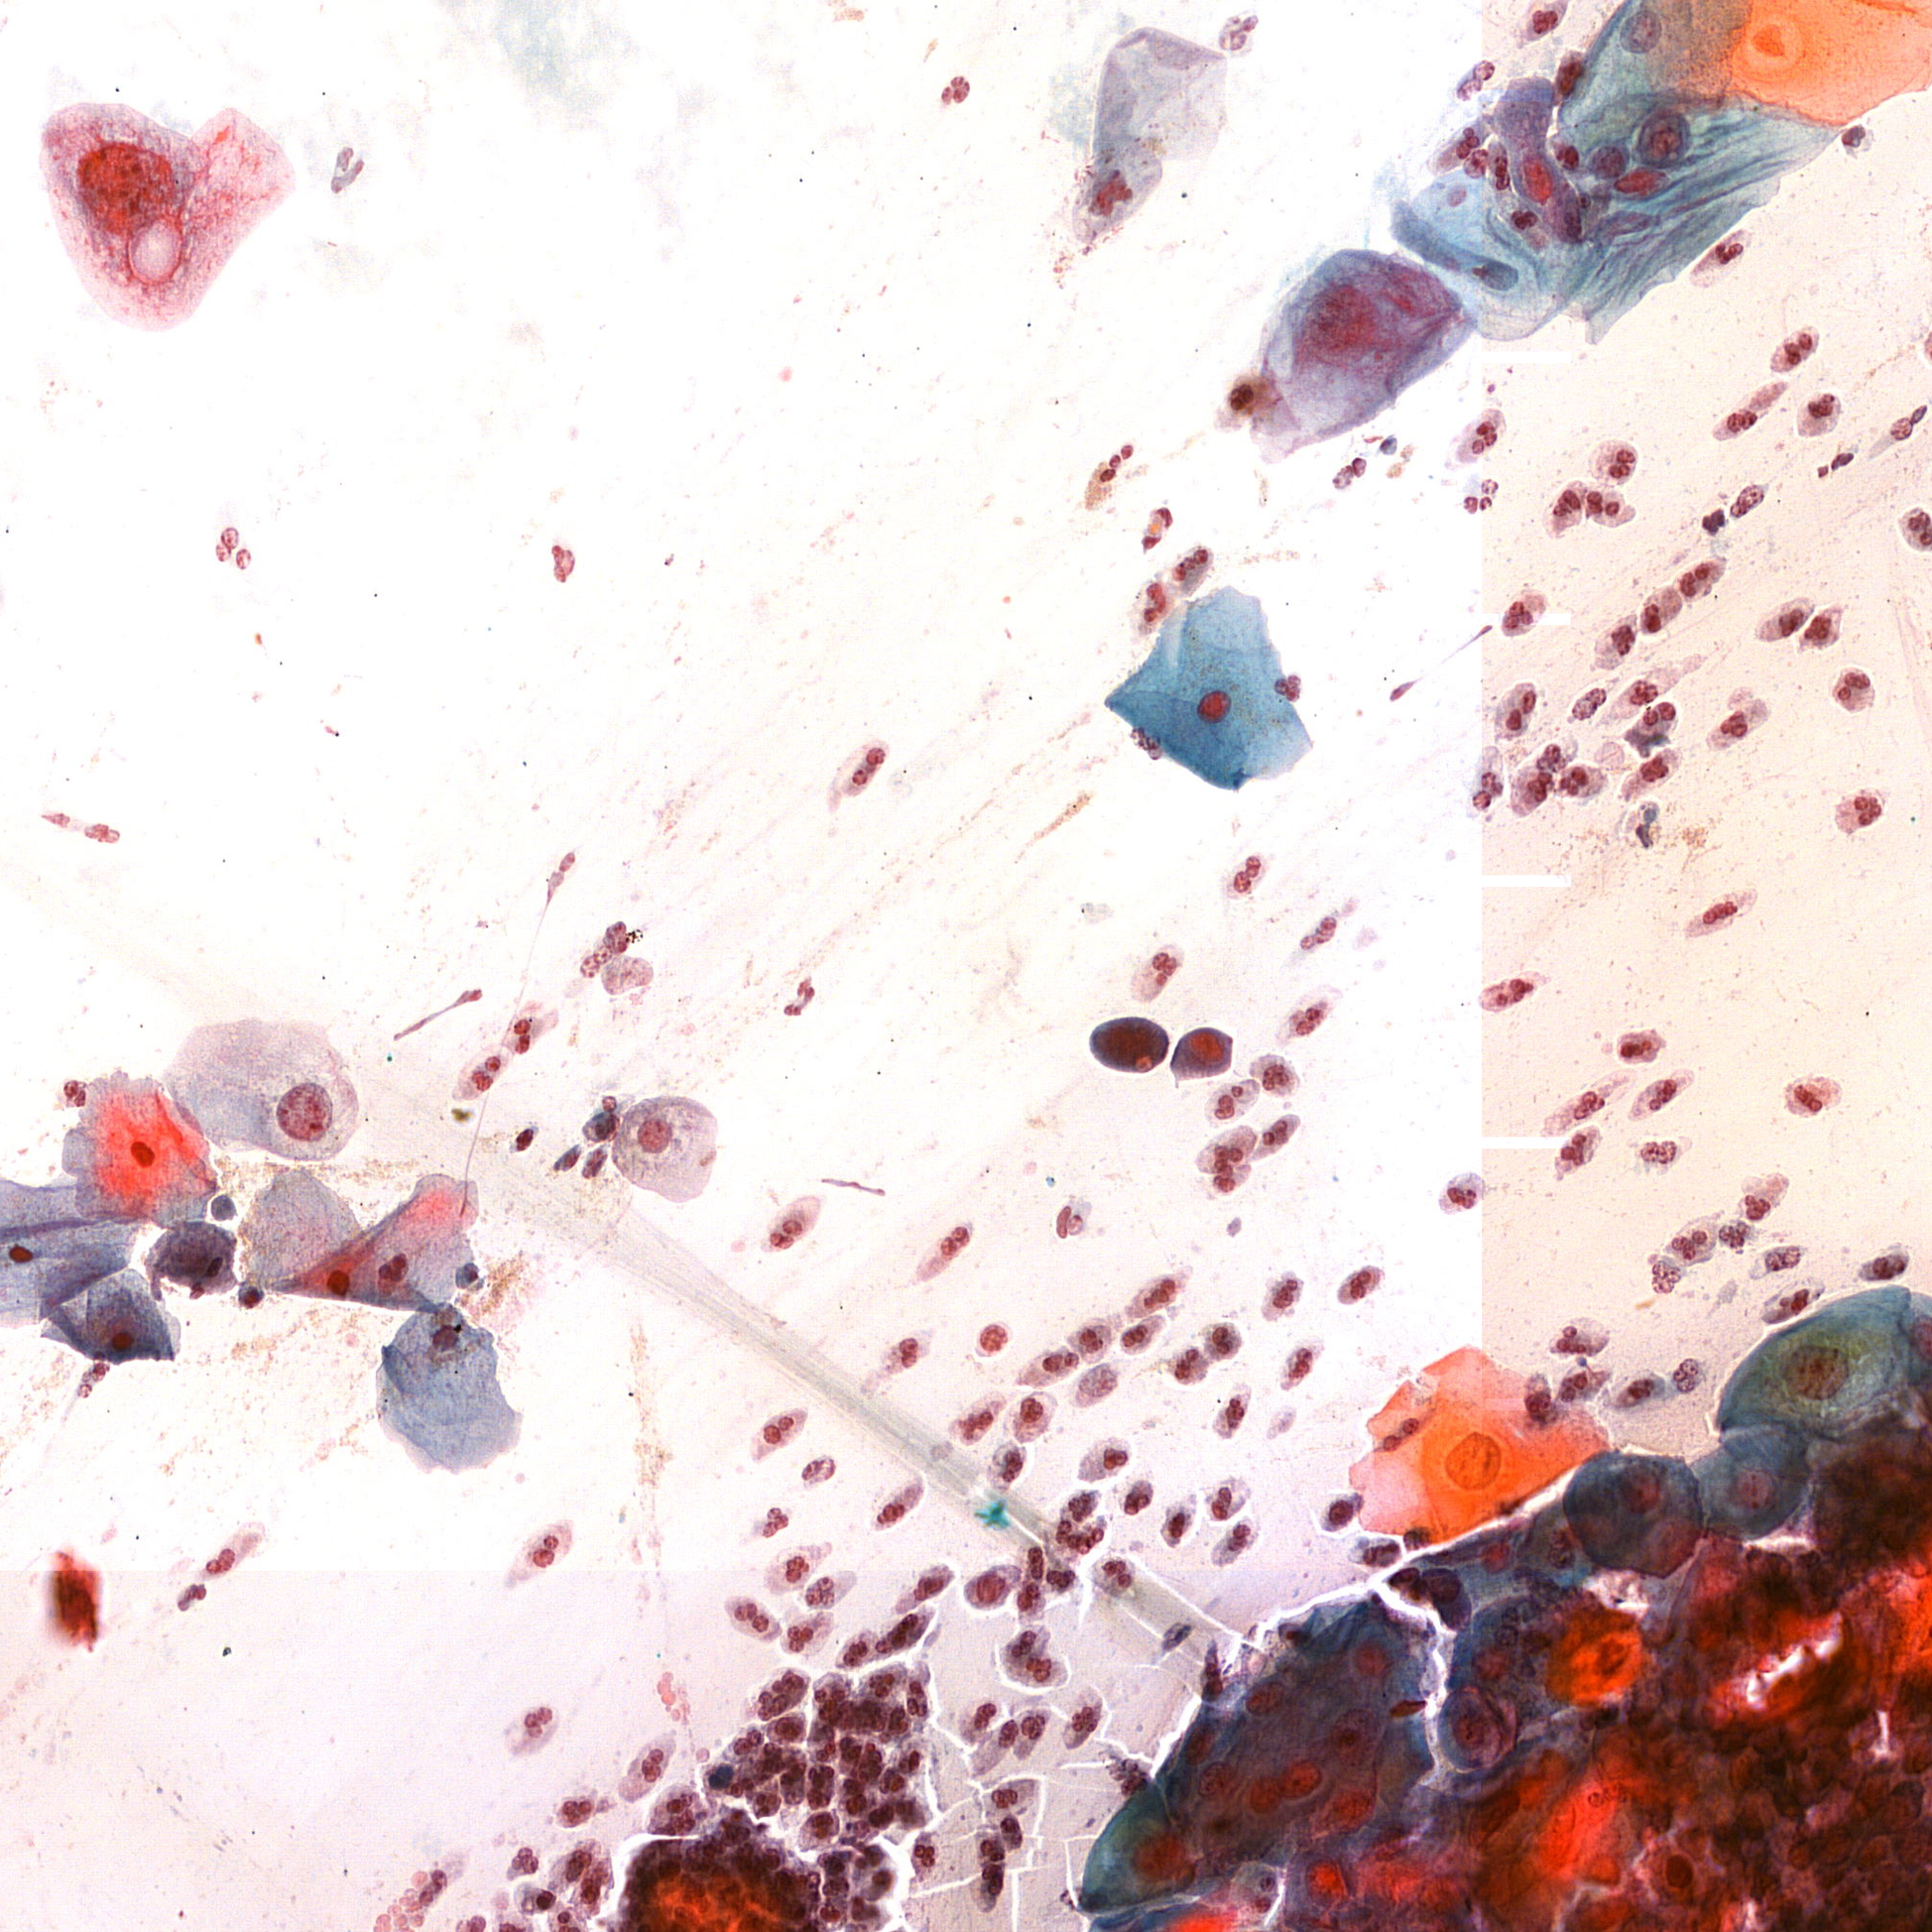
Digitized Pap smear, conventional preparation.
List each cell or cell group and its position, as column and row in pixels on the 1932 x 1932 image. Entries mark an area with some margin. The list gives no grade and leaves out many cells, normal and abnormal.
Normal, NILM at column 1843, row 35
Epithelial cell abnormality at column 179, row 213
Epithelial cell abnormality at column 1370, row 341
Normal, NILM at column 1207, row 688
Normal, NILM at column 96, row 1268
Normal, NILM at column 446, row 1388
Epithelial cell abnormality at column 1485, row 1452